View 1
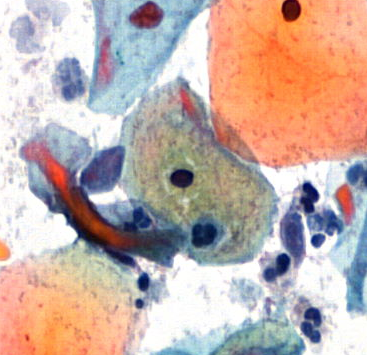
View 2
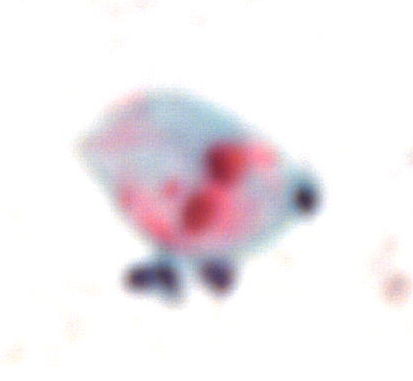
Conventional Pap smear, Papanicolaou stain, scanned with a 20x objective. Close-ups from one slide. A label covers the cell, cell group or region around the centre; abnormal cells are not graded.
View 1: negative for intraepithelial lesion or malignancy (NILM)
View 2: not suitable for evaluation